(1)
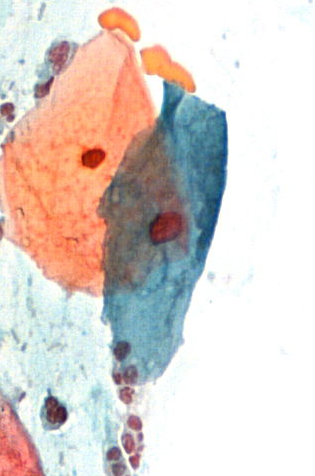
Digitized Pap smear, conventional preparation.
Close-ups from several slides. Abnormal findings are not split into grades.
Interpretation: negative for intraepithelial lesion or malignancy (NILM).
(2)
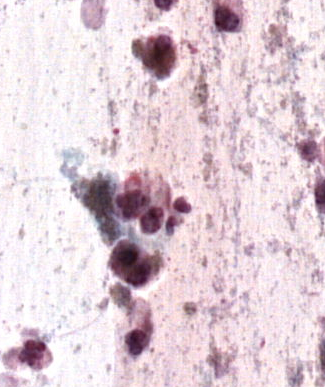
Classified as not suitable for evaluation.
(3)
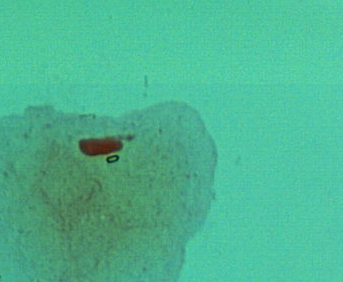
Not suitable for evaluation.
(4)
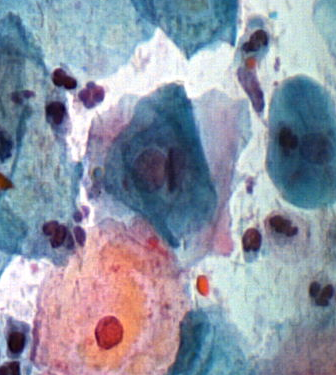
Interpretation: negative for intraepithelial lesion or malignancy (NILM).
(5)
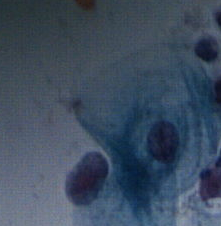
Interpretation: negative for intraepithelial lesion or malignancy (NILM).
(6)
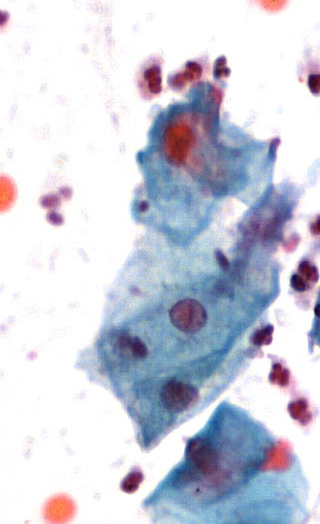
Negative for intraepithelial lesion or malignancy (NILM).
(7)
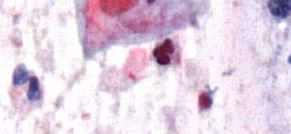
Read as not suitable for evaluation.
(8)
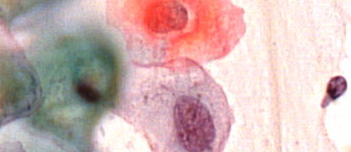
Classified as epithelial cell abnormality.